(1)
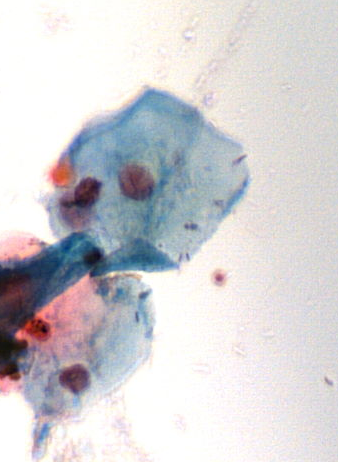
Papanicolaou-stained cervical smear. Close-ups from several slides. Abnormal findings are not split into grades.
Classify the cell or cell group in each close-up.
Classified as negative for intraepithelial lesion or malignancy (NILM).
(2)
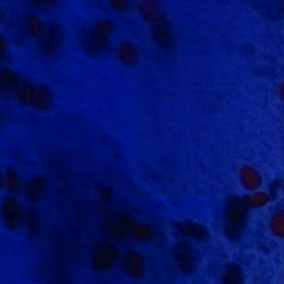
Classified as not interpretable.